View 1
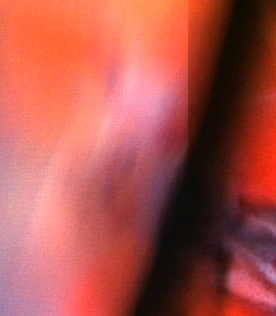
Cervical cytology (conventional smear), Papanicolaou stain.
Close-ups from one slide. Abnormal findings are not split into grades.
Interpretation: unsuitable for assessment.
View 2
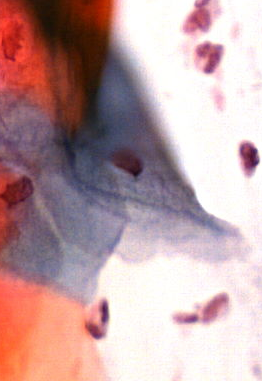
Classified as normal cells (NILM).
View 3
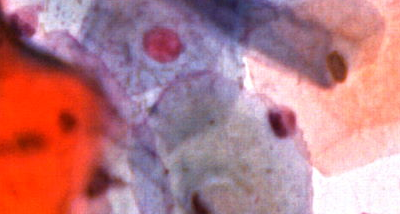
Unsuitable for assessment.
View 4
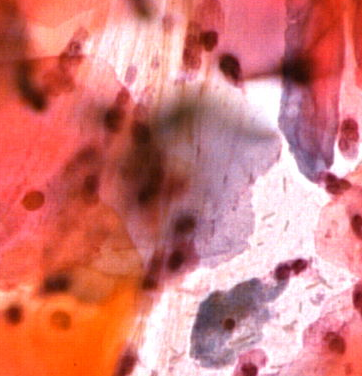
Read as unsuitable for assessment.
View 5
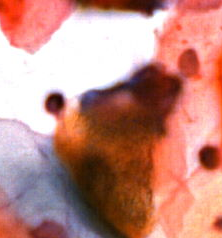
Read as unsuitable for assessment.
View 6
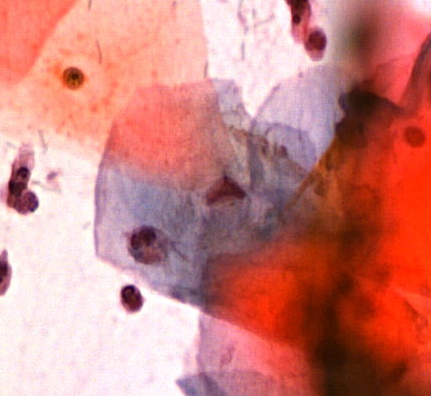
Read as normal cells (NILM).
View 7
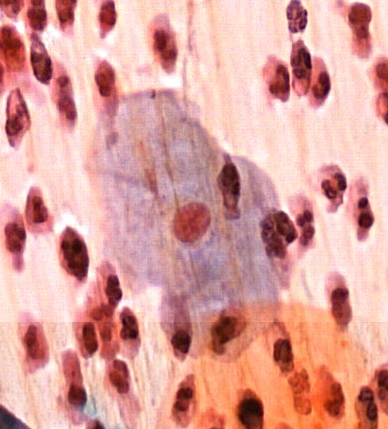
Normal cells (NILM).
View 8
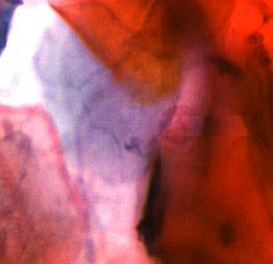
Classified as unsuitable for assessment.